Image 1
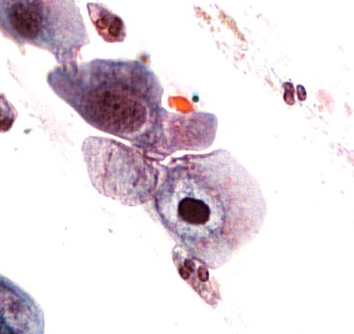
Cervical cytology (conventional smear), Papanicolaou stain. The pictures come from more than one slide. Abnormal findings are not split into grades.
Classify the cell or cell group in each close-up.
Read as abnormal cells (epithelial cell abnormality).
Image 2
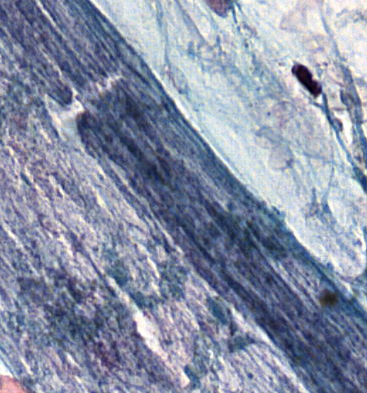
Seen here: unsuitable for assessment.
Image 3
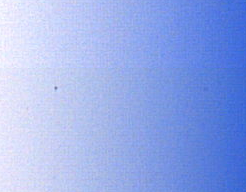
Classified as unsuitable for assessment.
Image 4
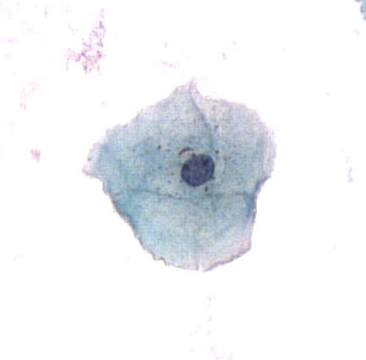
Classified as negative for intraepithelial lesion or malignancy (NILM).